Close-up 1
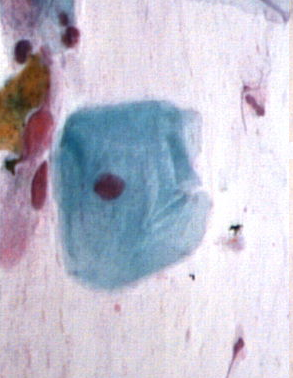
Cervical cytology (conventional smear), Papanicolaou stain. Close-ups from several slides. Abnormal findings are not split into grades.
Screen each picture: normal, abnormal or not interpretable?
Negative for intraepithelial lesion or malignancy (NILM).
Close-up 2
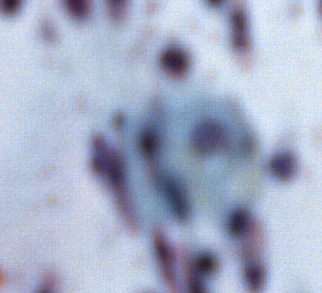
Read as not interpretable.
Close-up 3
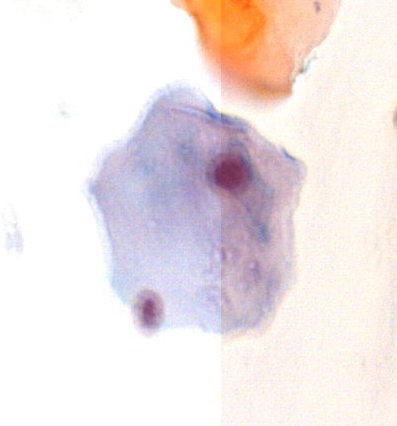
Interpretation: not interpretable.
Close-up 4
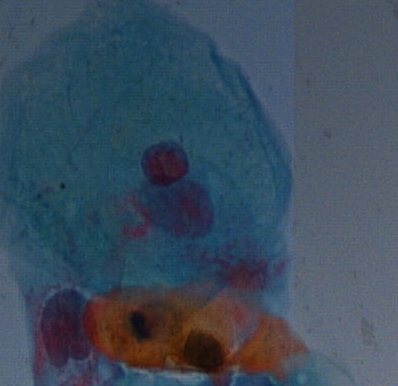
Abnormal cells (epithelial cell abnormality).
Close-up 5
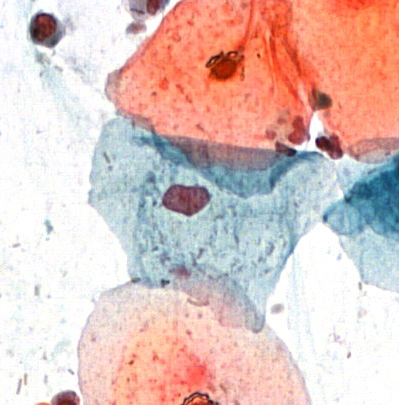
Read as negative for intraepithelial lesion or malignancy (NILM).